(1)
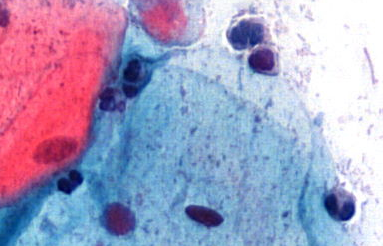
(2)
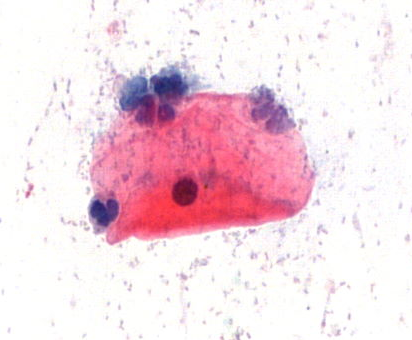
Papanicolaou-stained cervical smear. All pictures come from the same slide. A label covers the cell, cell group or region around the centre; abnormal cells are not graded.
Image 1: negative for intraepithelial lesion or malignancy (NILM)
Image 2: negative for intraepithelial lesion or malignancy (NILM)